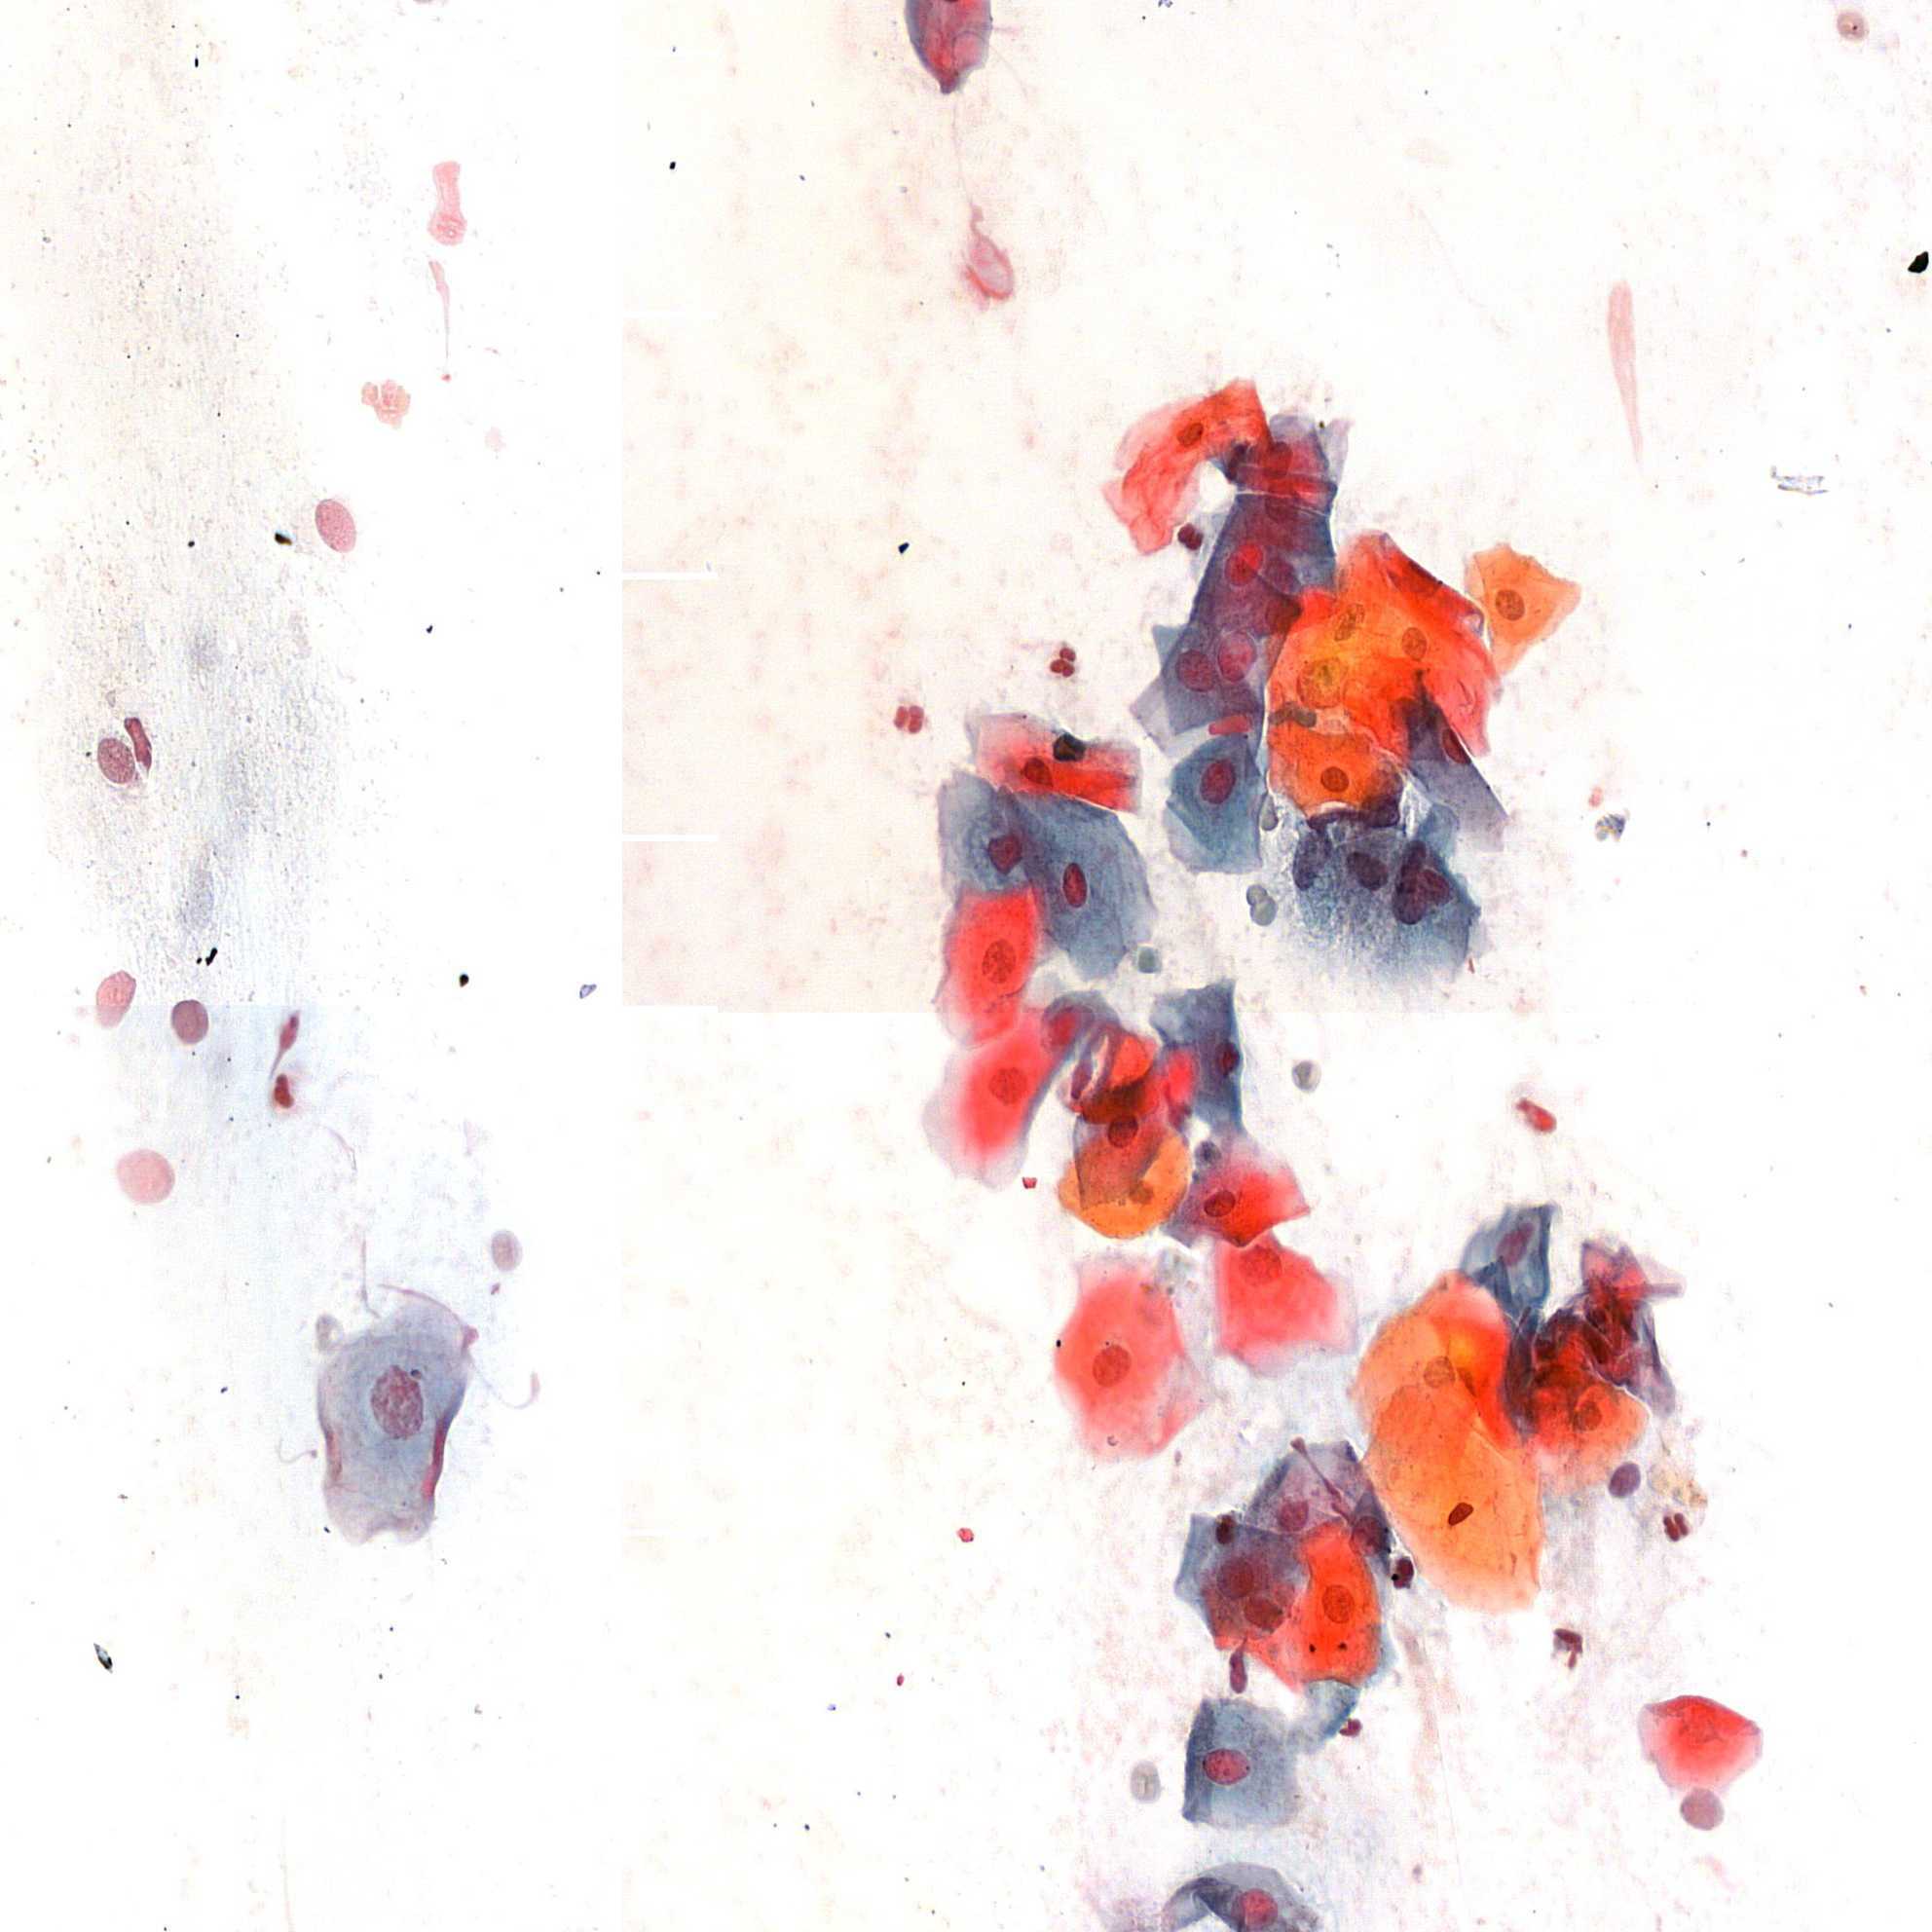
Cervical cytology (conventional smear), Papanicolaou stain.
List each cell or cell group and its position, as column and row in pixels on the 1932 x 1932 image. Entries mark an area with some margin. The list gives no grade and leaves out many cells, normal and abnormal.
1. Normal, NILM: column 1160, row 491
2. Normal, NILM: column 1122, row 1373
3. Normal, NILM: column 1495, row 1441
4. Abnormal cells (epithelial cell abnormality): column 384, row 1449
5. Normal, NILM: column 1292, row 1602